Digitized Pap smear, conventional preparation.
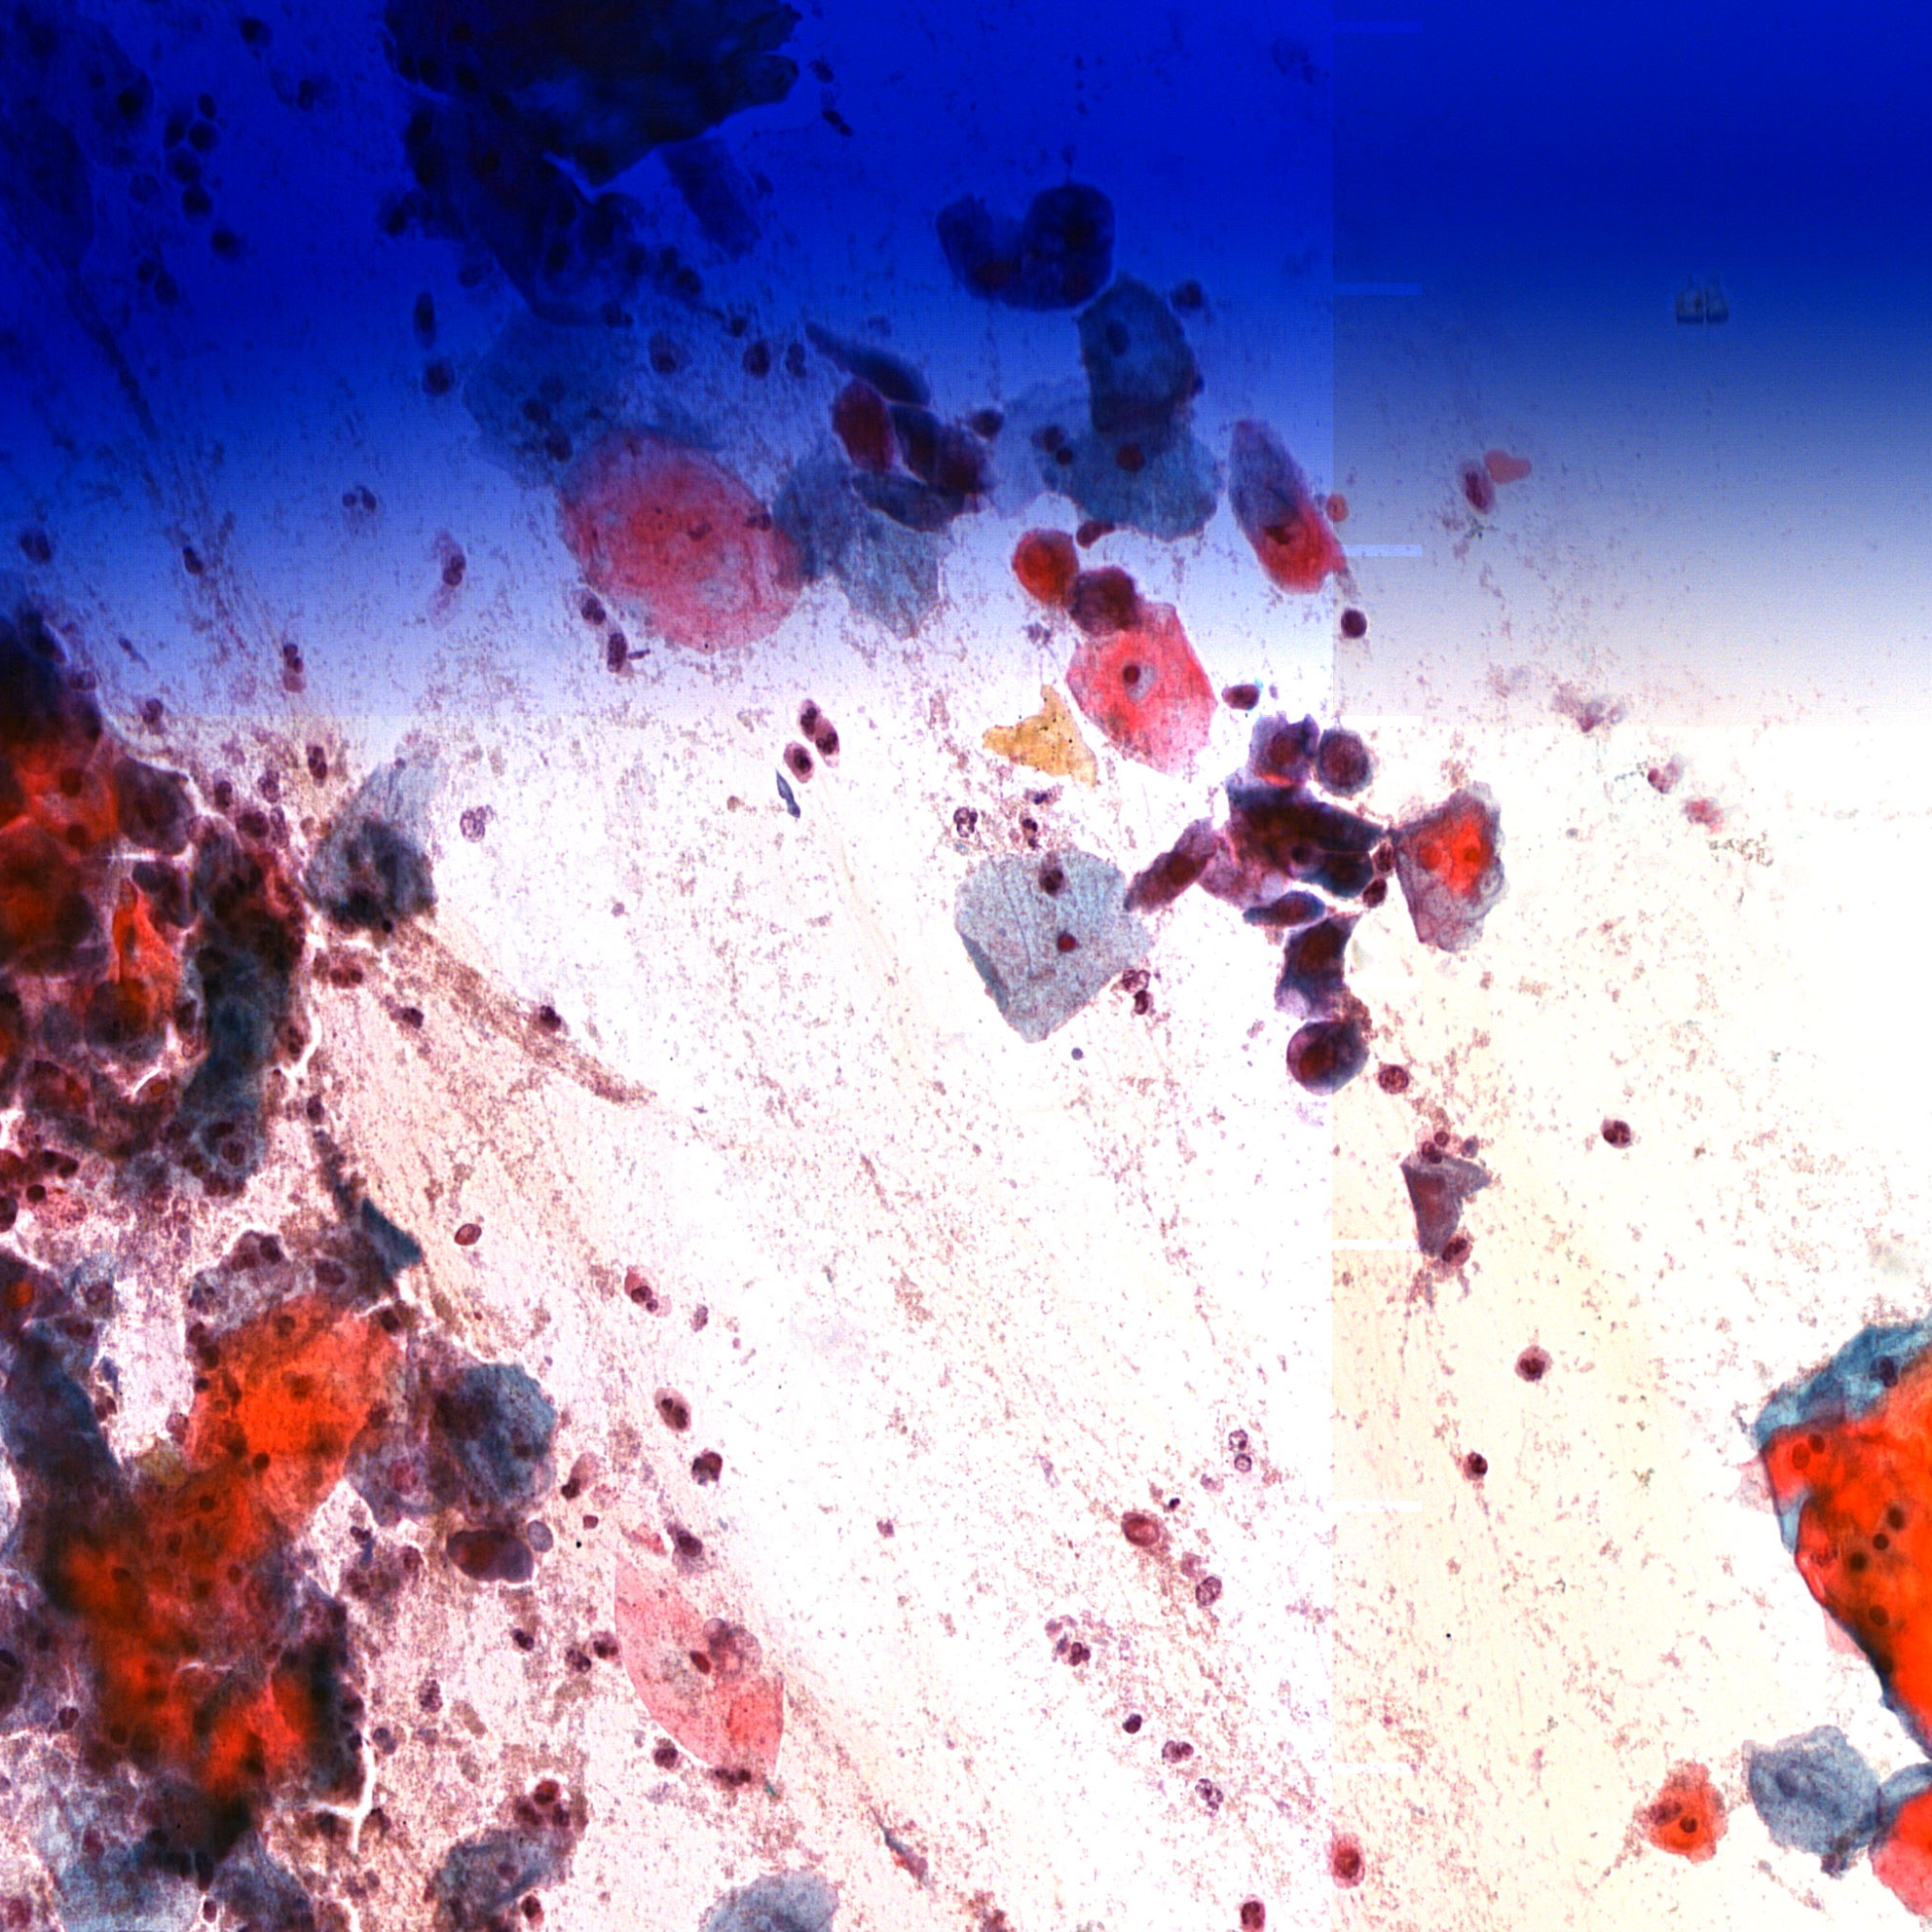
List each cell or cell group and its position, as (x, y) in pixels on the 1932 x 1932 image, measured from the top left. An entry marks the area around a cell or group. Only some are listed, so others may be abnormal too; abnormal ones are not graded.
Normal cells (NILM): (1110, 506); (1363, 567); (1126, 664); (1053, 944); (1851, 1534); (476, 1540); (703, 1702)
Not interpretable: (425, 298); (906, 578)